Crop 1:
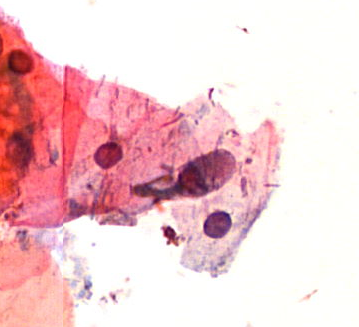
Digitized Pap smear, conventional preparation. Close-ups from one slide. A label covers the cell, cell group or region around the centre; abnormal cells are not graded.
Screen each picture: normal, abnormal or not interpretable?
Interpretation: no epithelial abnormality (NILM).
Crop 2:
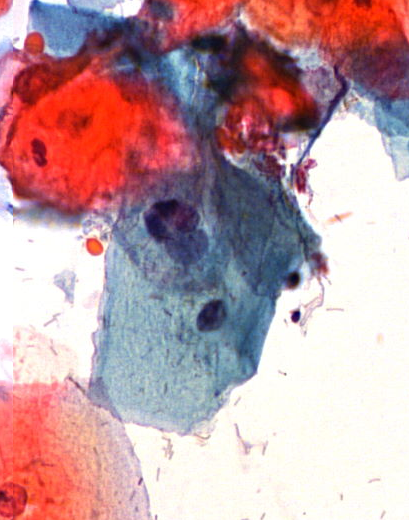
Read as no epithelial abnormality (NILM).
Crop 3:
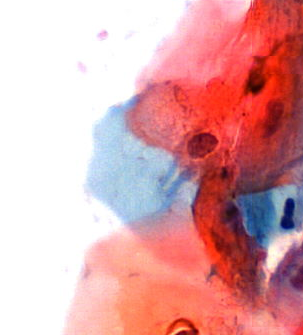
Classified as unsuitable for assessment.
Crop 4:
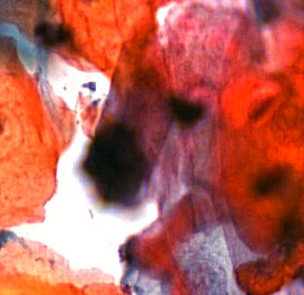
Seen here: unsuitable for assessment.
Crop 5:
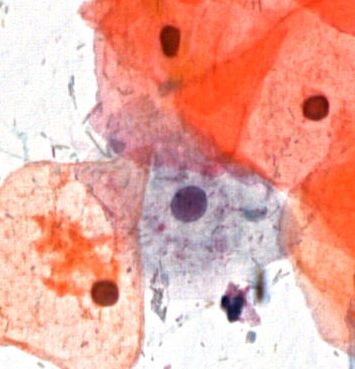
Read as no epithelial abnormality (NILM).
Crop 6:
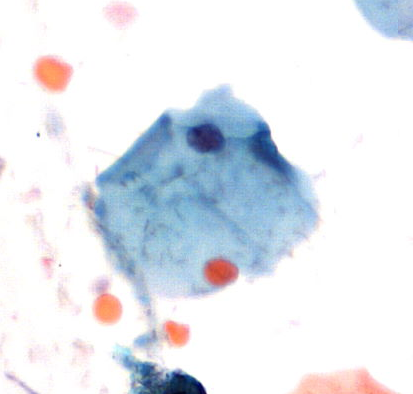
No epithelial abnormality (NILM).